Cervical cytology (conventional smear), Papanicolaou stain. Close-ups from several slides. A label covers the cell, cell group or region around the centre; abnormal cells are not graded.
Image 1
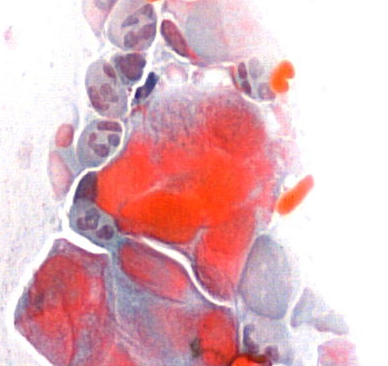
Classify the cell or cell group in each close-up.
Read as abnormal cells (epithelial cell abnormality).
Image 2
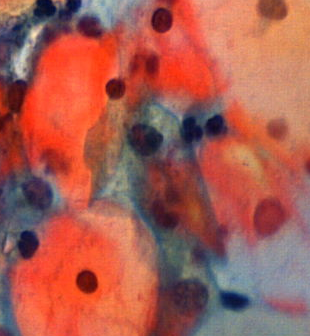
Interpretation: negative for intraepithelial lesion or malignancy (NILM).
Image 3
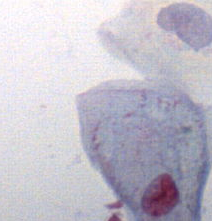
Seen here: not interpretable.
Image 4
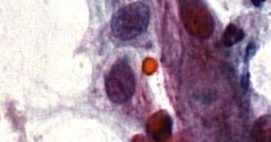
Read as abnormal cells (epithelial cell abnormality).